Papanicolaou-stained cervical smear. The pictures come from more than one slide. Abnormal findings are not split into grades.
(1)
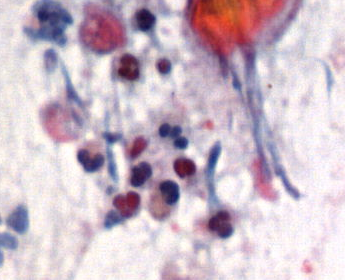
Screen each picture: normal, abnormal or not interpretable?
Unsuitable for assessment.
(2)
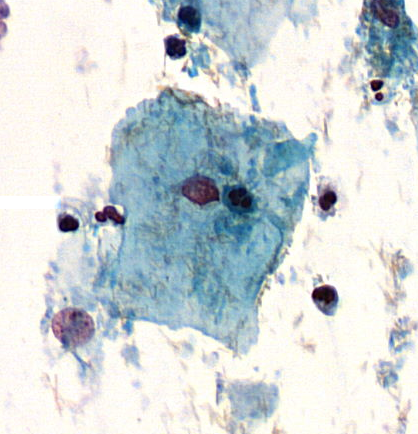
No epithelial abnormality (NILM).
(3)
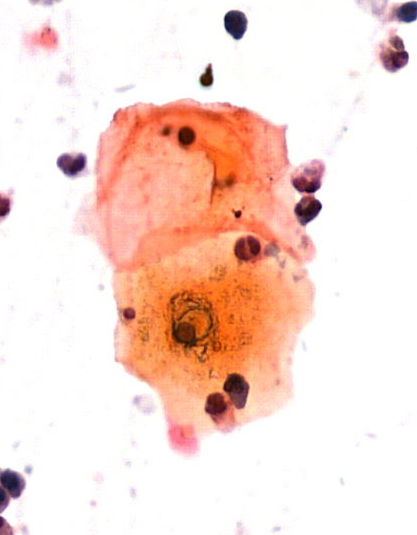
Classified as no epithelial abnormality (NILM).